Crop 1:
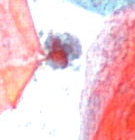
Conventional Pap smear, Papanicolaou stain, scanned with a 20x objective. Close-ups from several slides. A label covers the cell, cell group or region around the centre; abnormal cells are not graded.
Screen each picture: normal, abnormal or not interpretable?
Read as not suitable for evaluation.
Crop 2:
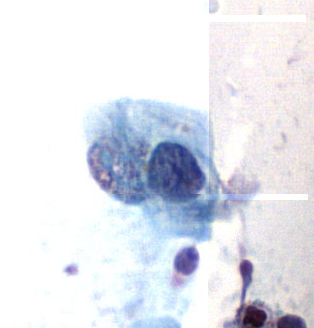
Interpretation: epithelial cell abnormality.
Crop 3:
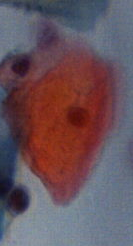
Classified as no epithelial abnormality (NILM).
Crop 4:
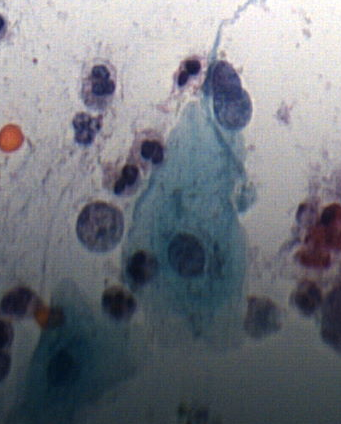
Interpretation: epithelial cell abnormality.
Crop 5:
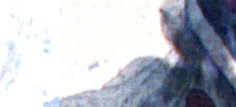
Interpretation: not suitable for evaluation.
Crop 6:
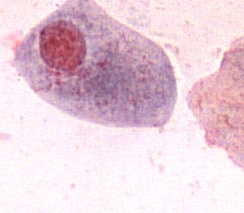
Epithelial cell abnormality.